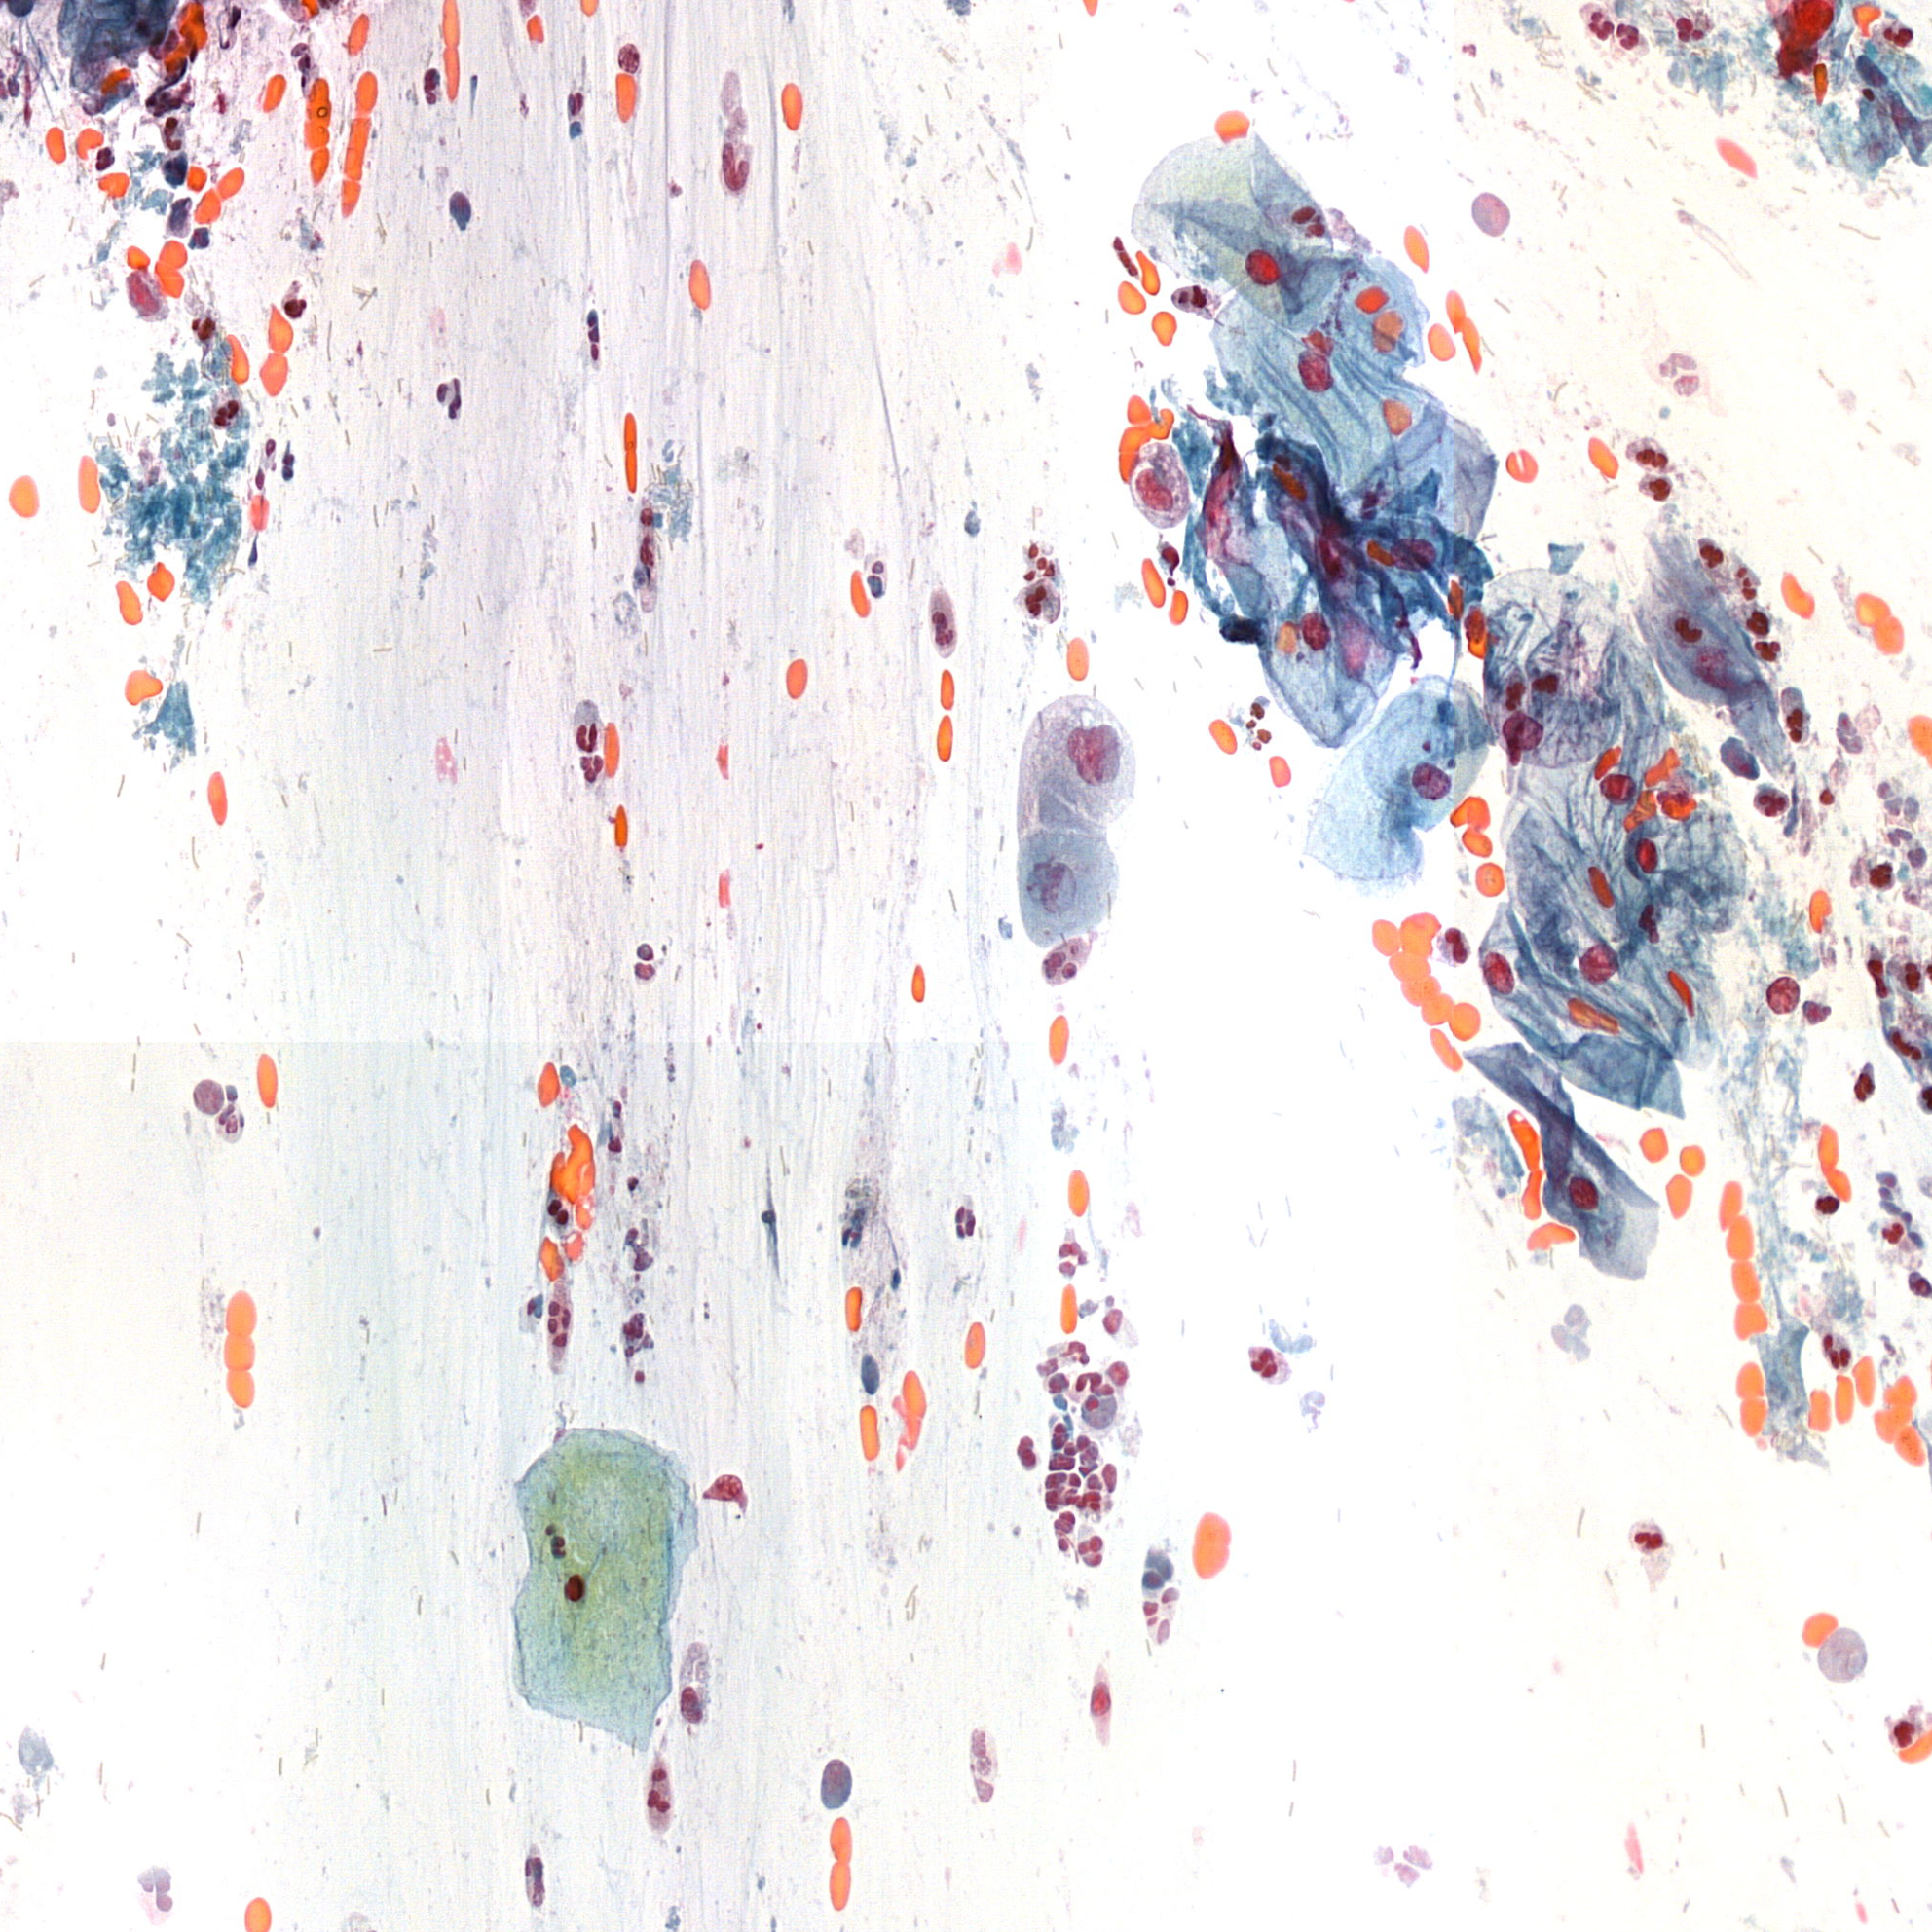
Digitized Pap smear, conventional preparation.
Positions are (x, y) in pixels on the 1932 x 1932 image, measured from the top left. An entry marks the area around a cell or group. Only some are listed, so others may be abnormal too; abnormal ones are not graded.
1. Normal cells (NILM): (1714, 634)
2. Normal cells (NILM): (1325, 712)
3. Epithelial cell abnormality: (1070, 835)
4. Normal cells (NILM): (605, 1584)